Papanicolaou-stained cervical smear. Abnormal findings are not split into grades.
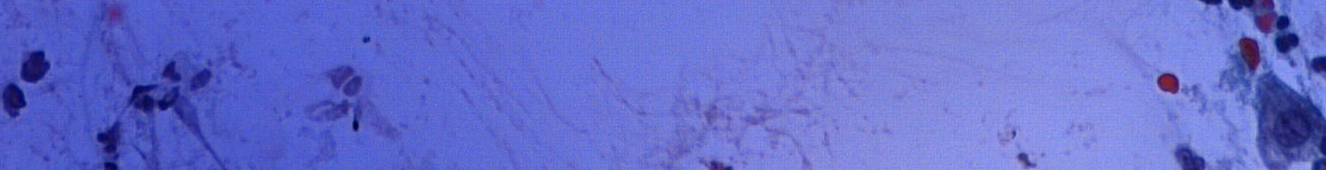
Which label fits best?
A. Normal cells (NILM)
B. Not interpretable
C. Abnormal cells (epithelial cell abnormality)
B. Not interpretable